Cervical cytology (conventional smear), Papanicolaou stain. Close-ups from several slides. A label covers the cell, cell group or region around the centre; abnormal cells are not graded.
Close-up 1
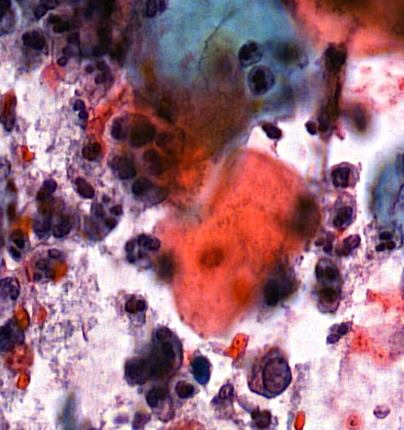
Screening result: unsuitable for assessment
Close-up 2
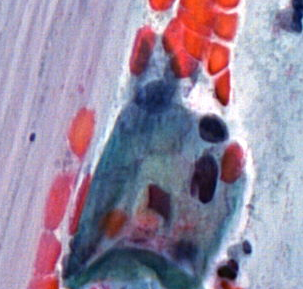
Screening result: no epithelial abnormality (NILM)
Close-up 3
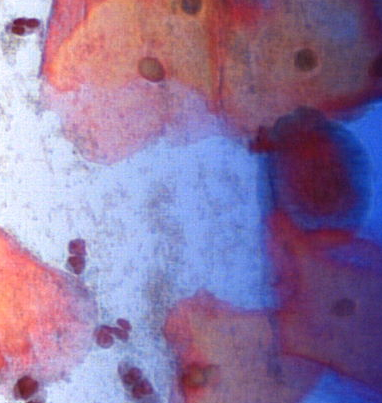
Screening result: unsuitable for assessment